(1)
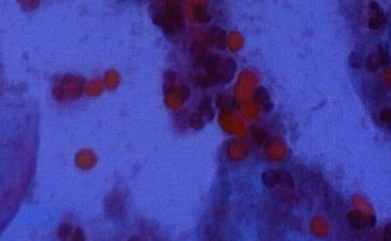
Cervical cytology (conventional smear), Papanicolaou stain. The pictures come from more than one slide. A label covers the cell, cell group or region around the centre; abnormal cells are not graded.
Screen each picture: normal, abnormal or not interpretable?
Classified as not suitable for evaluation.
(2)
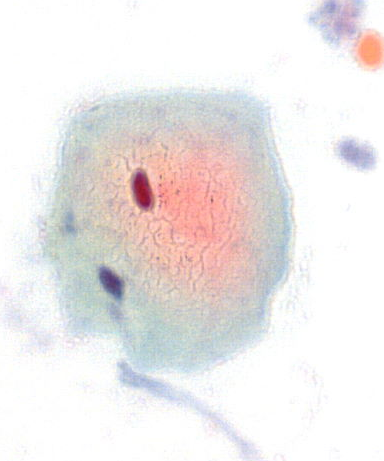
Seen here: not suitable for evaluation.
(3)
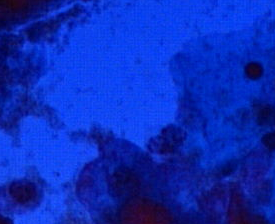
Read as not suitable for evaluation.
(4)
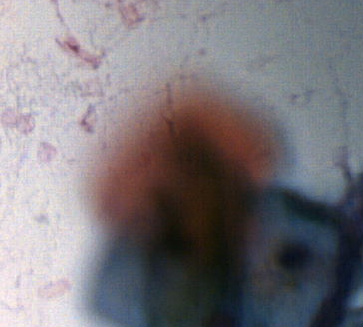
Classified as not suitable for evaluation.
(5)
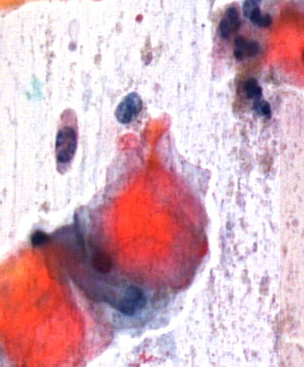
Interpretation: no epithelial abnormality (NILM).